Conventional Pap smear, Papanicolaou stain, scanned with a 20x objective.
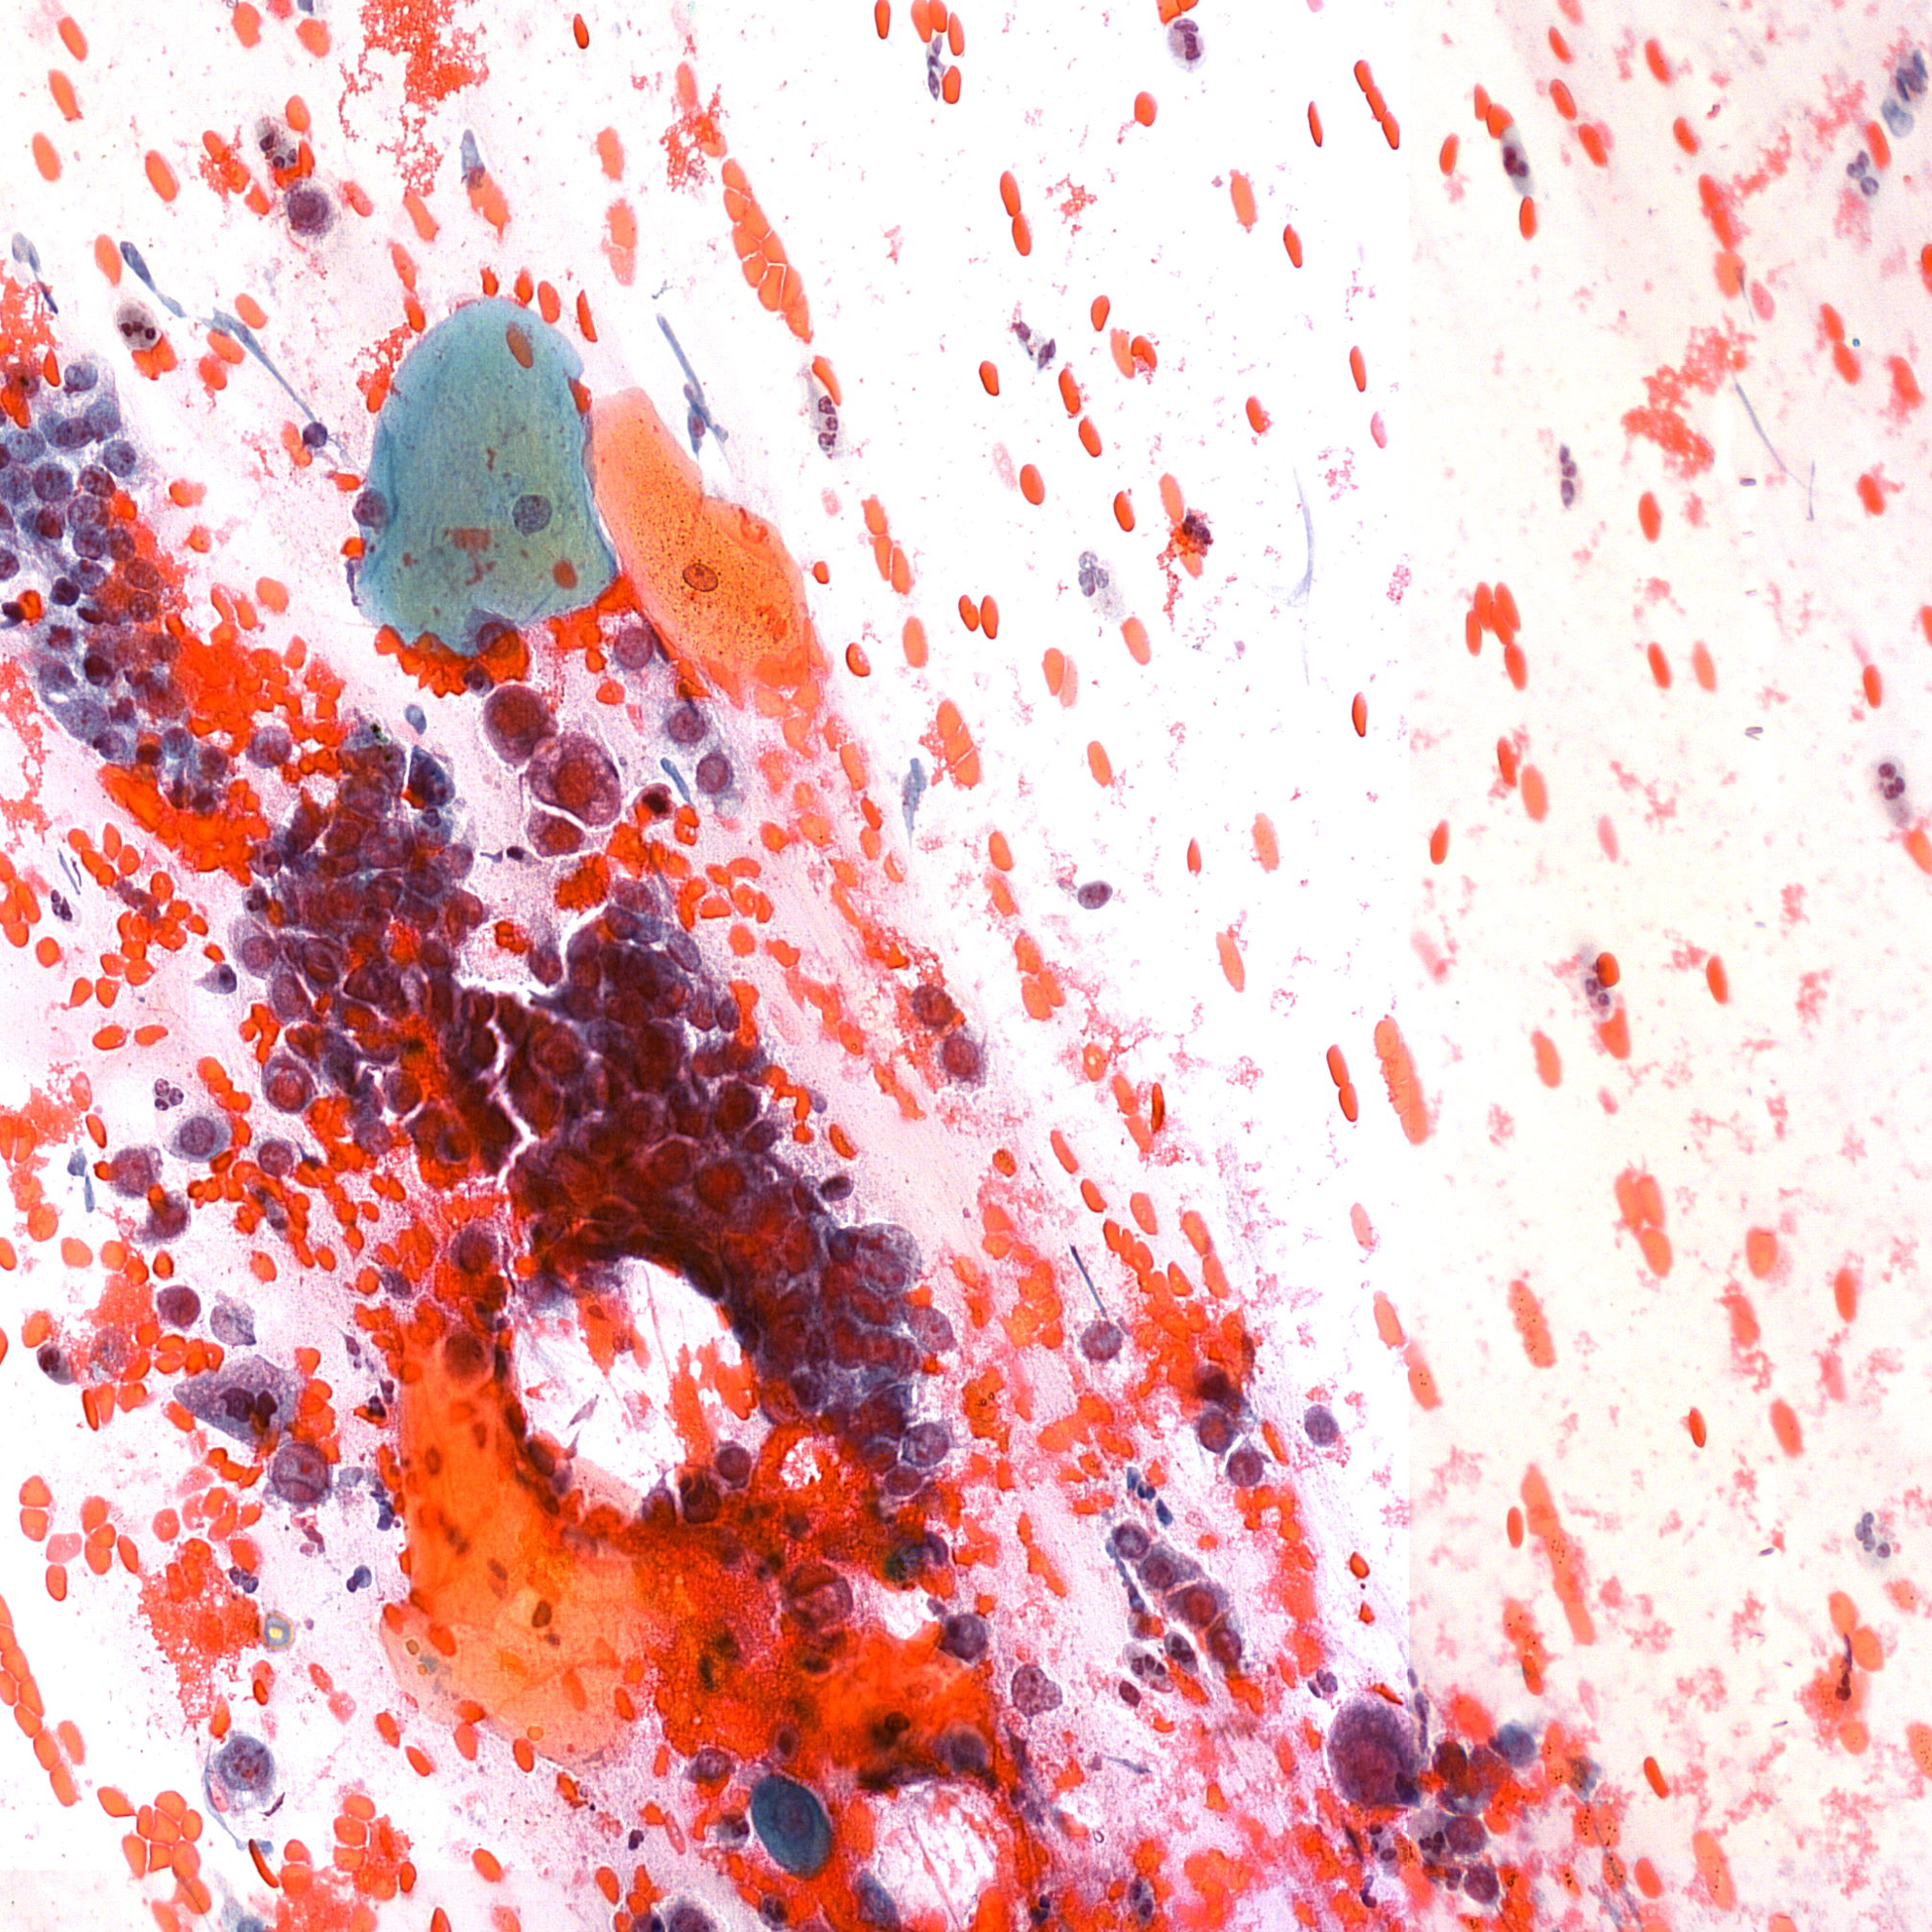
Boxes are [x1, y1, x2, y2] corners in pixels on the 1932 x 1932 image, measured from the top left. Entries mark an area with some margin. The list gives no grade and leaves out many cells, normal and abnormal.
1. Not interpretable: [0, 725, 137, 1033]
2. Epithelial cell abnormality: [128, 1278, 423, 1548]
3. Not interpretable: [0, 1500, 137, 1829]
4. Not interpretable: [29, 1707, 310, 1932]
5. Not interpretable: [538, 1778, 759, 1932]